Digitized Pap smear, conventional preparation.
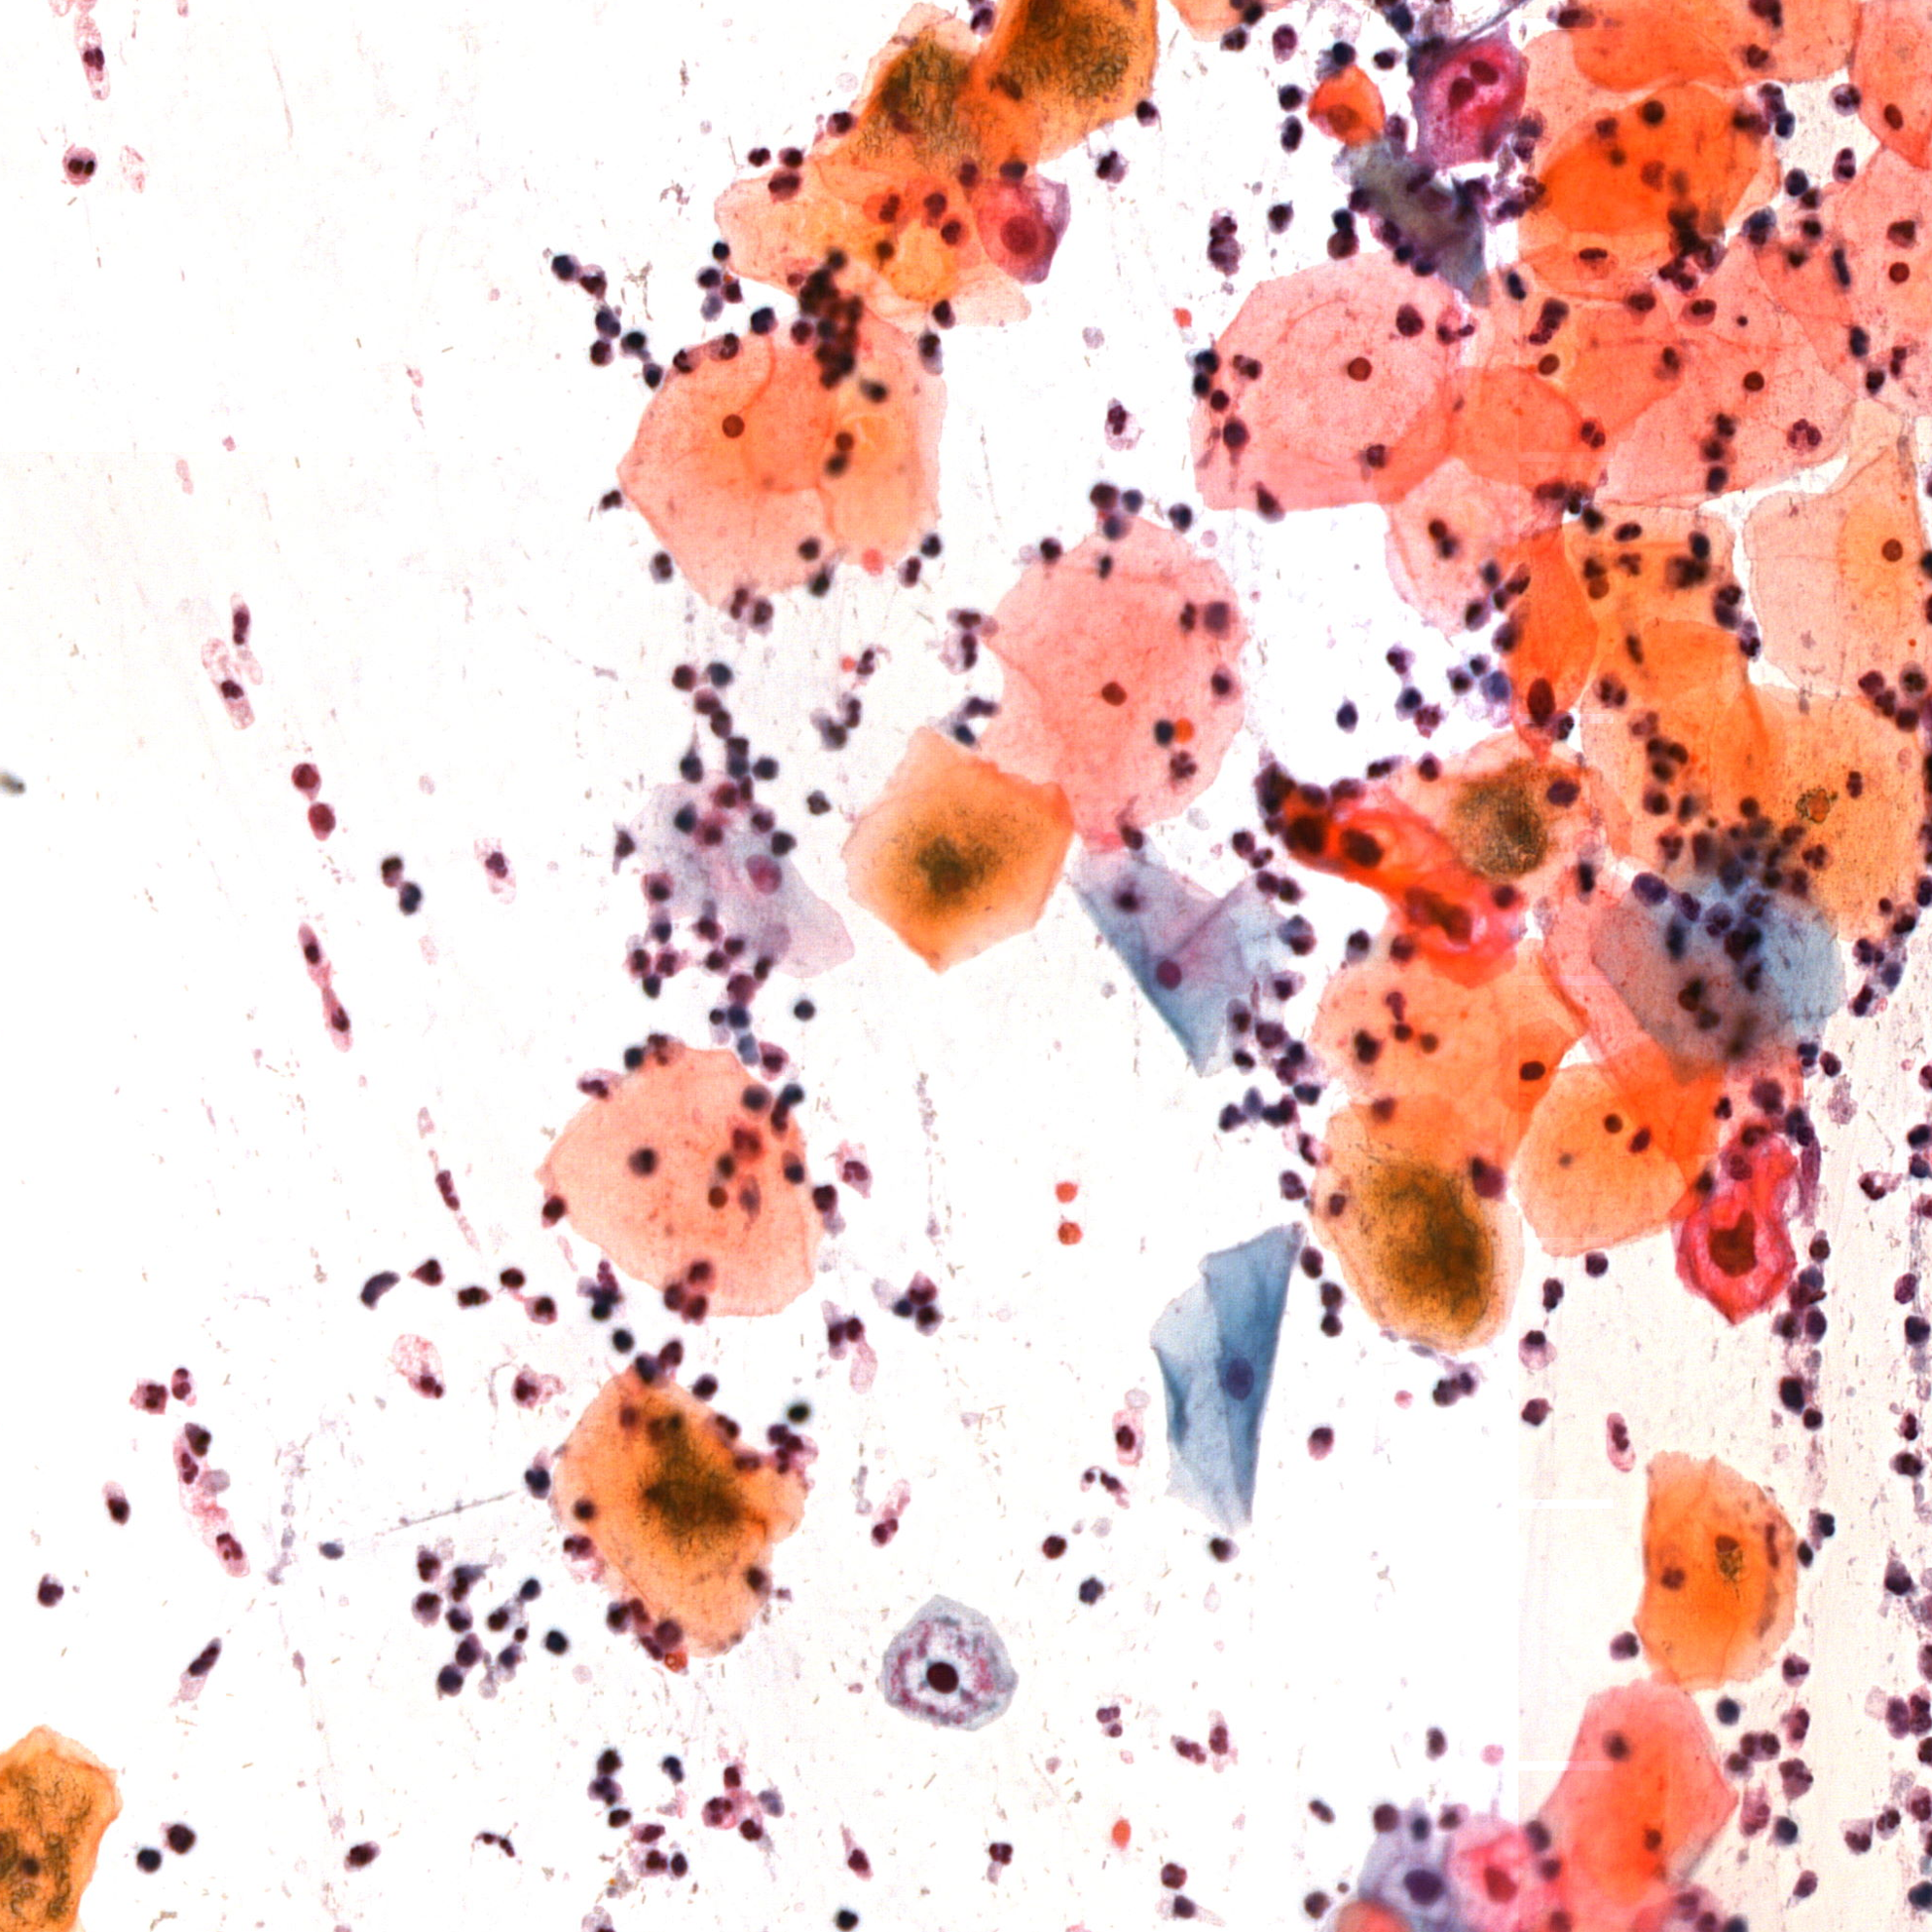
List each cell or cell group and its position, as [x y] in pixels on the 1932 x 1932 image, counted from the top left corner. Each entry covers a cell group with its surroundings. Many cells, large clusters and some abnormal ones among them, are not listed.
- [1345 73]: abnormal cells (epithelial cell abnormality)
- [714 854]: normal, NILM
- [687 1181]: normal, NILM
- [1229 1372]: normal, NILM
- [679 1519]: normal, NILM
- [1726 1575]: normal, NILM
- [58 1818]: normal, NILM